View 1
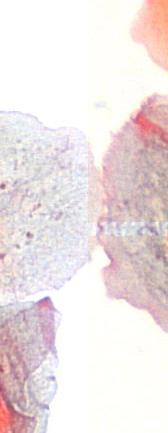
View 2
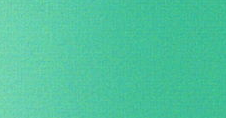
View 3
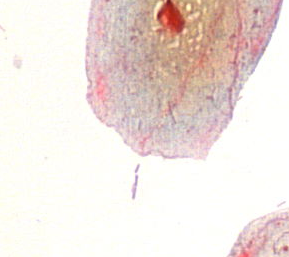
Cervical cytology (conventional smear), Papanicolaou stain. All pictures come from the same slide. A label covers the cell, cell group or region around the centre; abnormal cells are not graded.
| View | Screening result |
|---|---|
| 1 | not suitable for evaluation |
| 2 | not suitable for evaluation |
| 3 | not suitable for evaluation |